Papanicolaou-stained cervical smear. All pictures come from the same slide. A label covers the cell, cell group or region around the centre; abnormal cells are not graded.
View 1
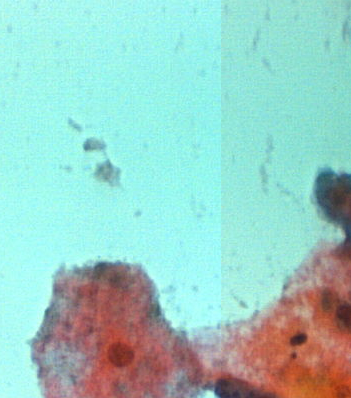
{"screening_result": "not interpretable"}
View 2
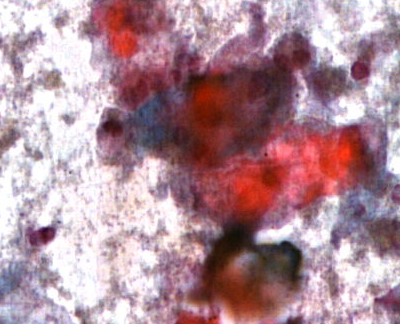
{"screening_result": "not interpretable"}
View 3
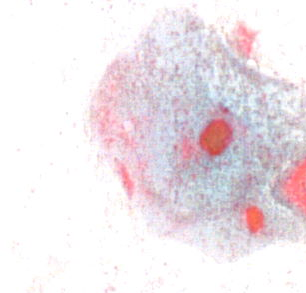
{"screening_result": "not interpretable"}
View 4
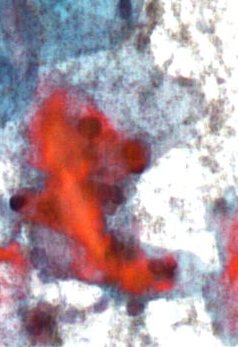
{"screening_result": "normal cells (NILM)"}
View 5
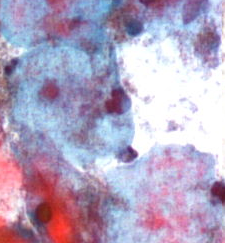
{"screening_result": "normal cells (NILM)"}
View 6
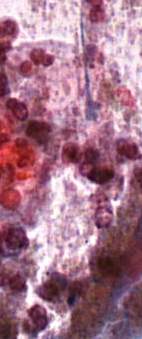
{"screening_result": "not interpretable"}
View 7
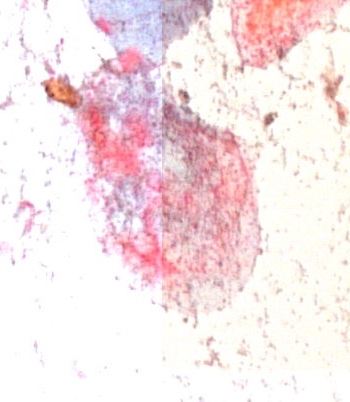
{"screening_result": "not interpretable"}
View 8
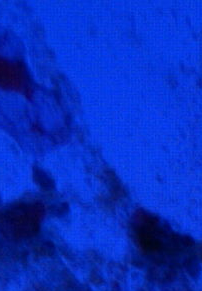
{"screening_result": "not interpretable"}